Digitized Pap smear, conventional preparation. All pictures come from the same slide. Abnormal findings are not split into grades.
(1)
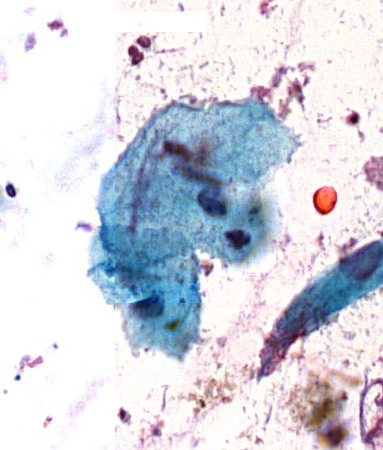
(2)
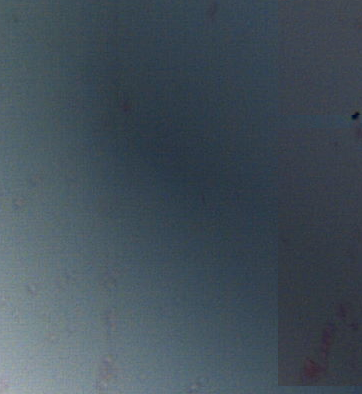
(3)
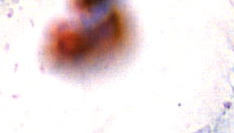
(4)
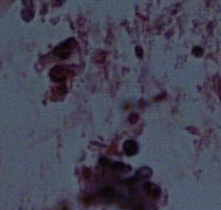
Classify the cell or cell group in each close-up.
Image 1: not suitable for evaluation
Image 2: not suitable for evaluation
Image 3: not suitable for evaluation
Image 4: not suitable for evaluation